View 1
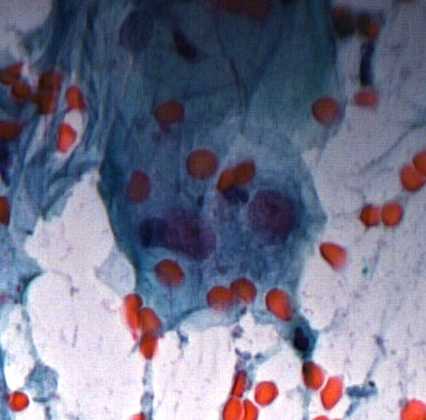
Digitized Pap smear, conventional preparation.
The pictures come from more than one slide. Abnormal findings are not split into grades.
Screening result: epithelial cell abnormality
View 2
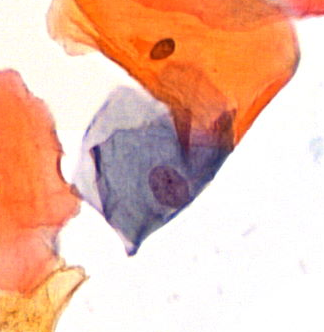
Screening result: normal, NILM
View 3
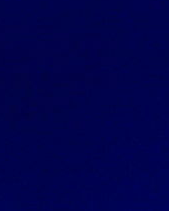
Screening result: not interpretable
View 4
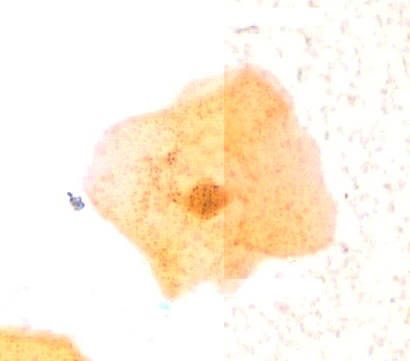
Screening result: normal, NILM